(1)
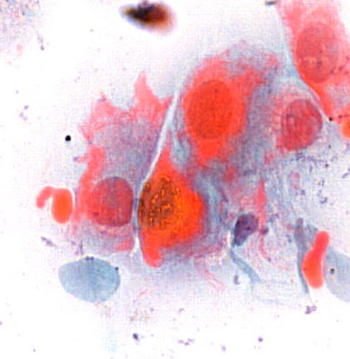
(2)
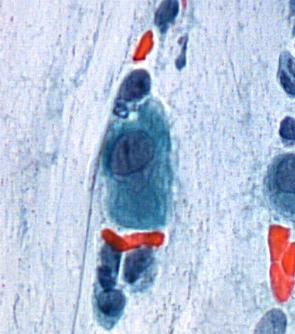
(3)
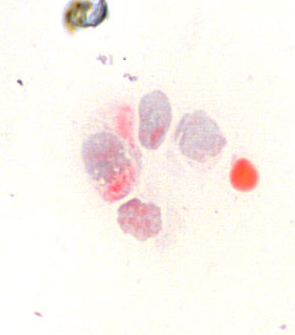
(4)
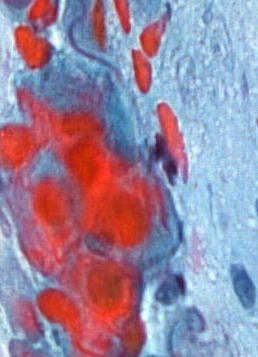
Cervical cytology (conventional smear), Papanicolaou stain.
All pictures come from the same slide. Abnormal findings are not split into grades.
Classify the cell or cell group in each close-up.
Image 1: epithelial cell abnormality
Image 2: normal cells (NILM)
Image 3: not interpretable
Image 4: normal cells (NILM)